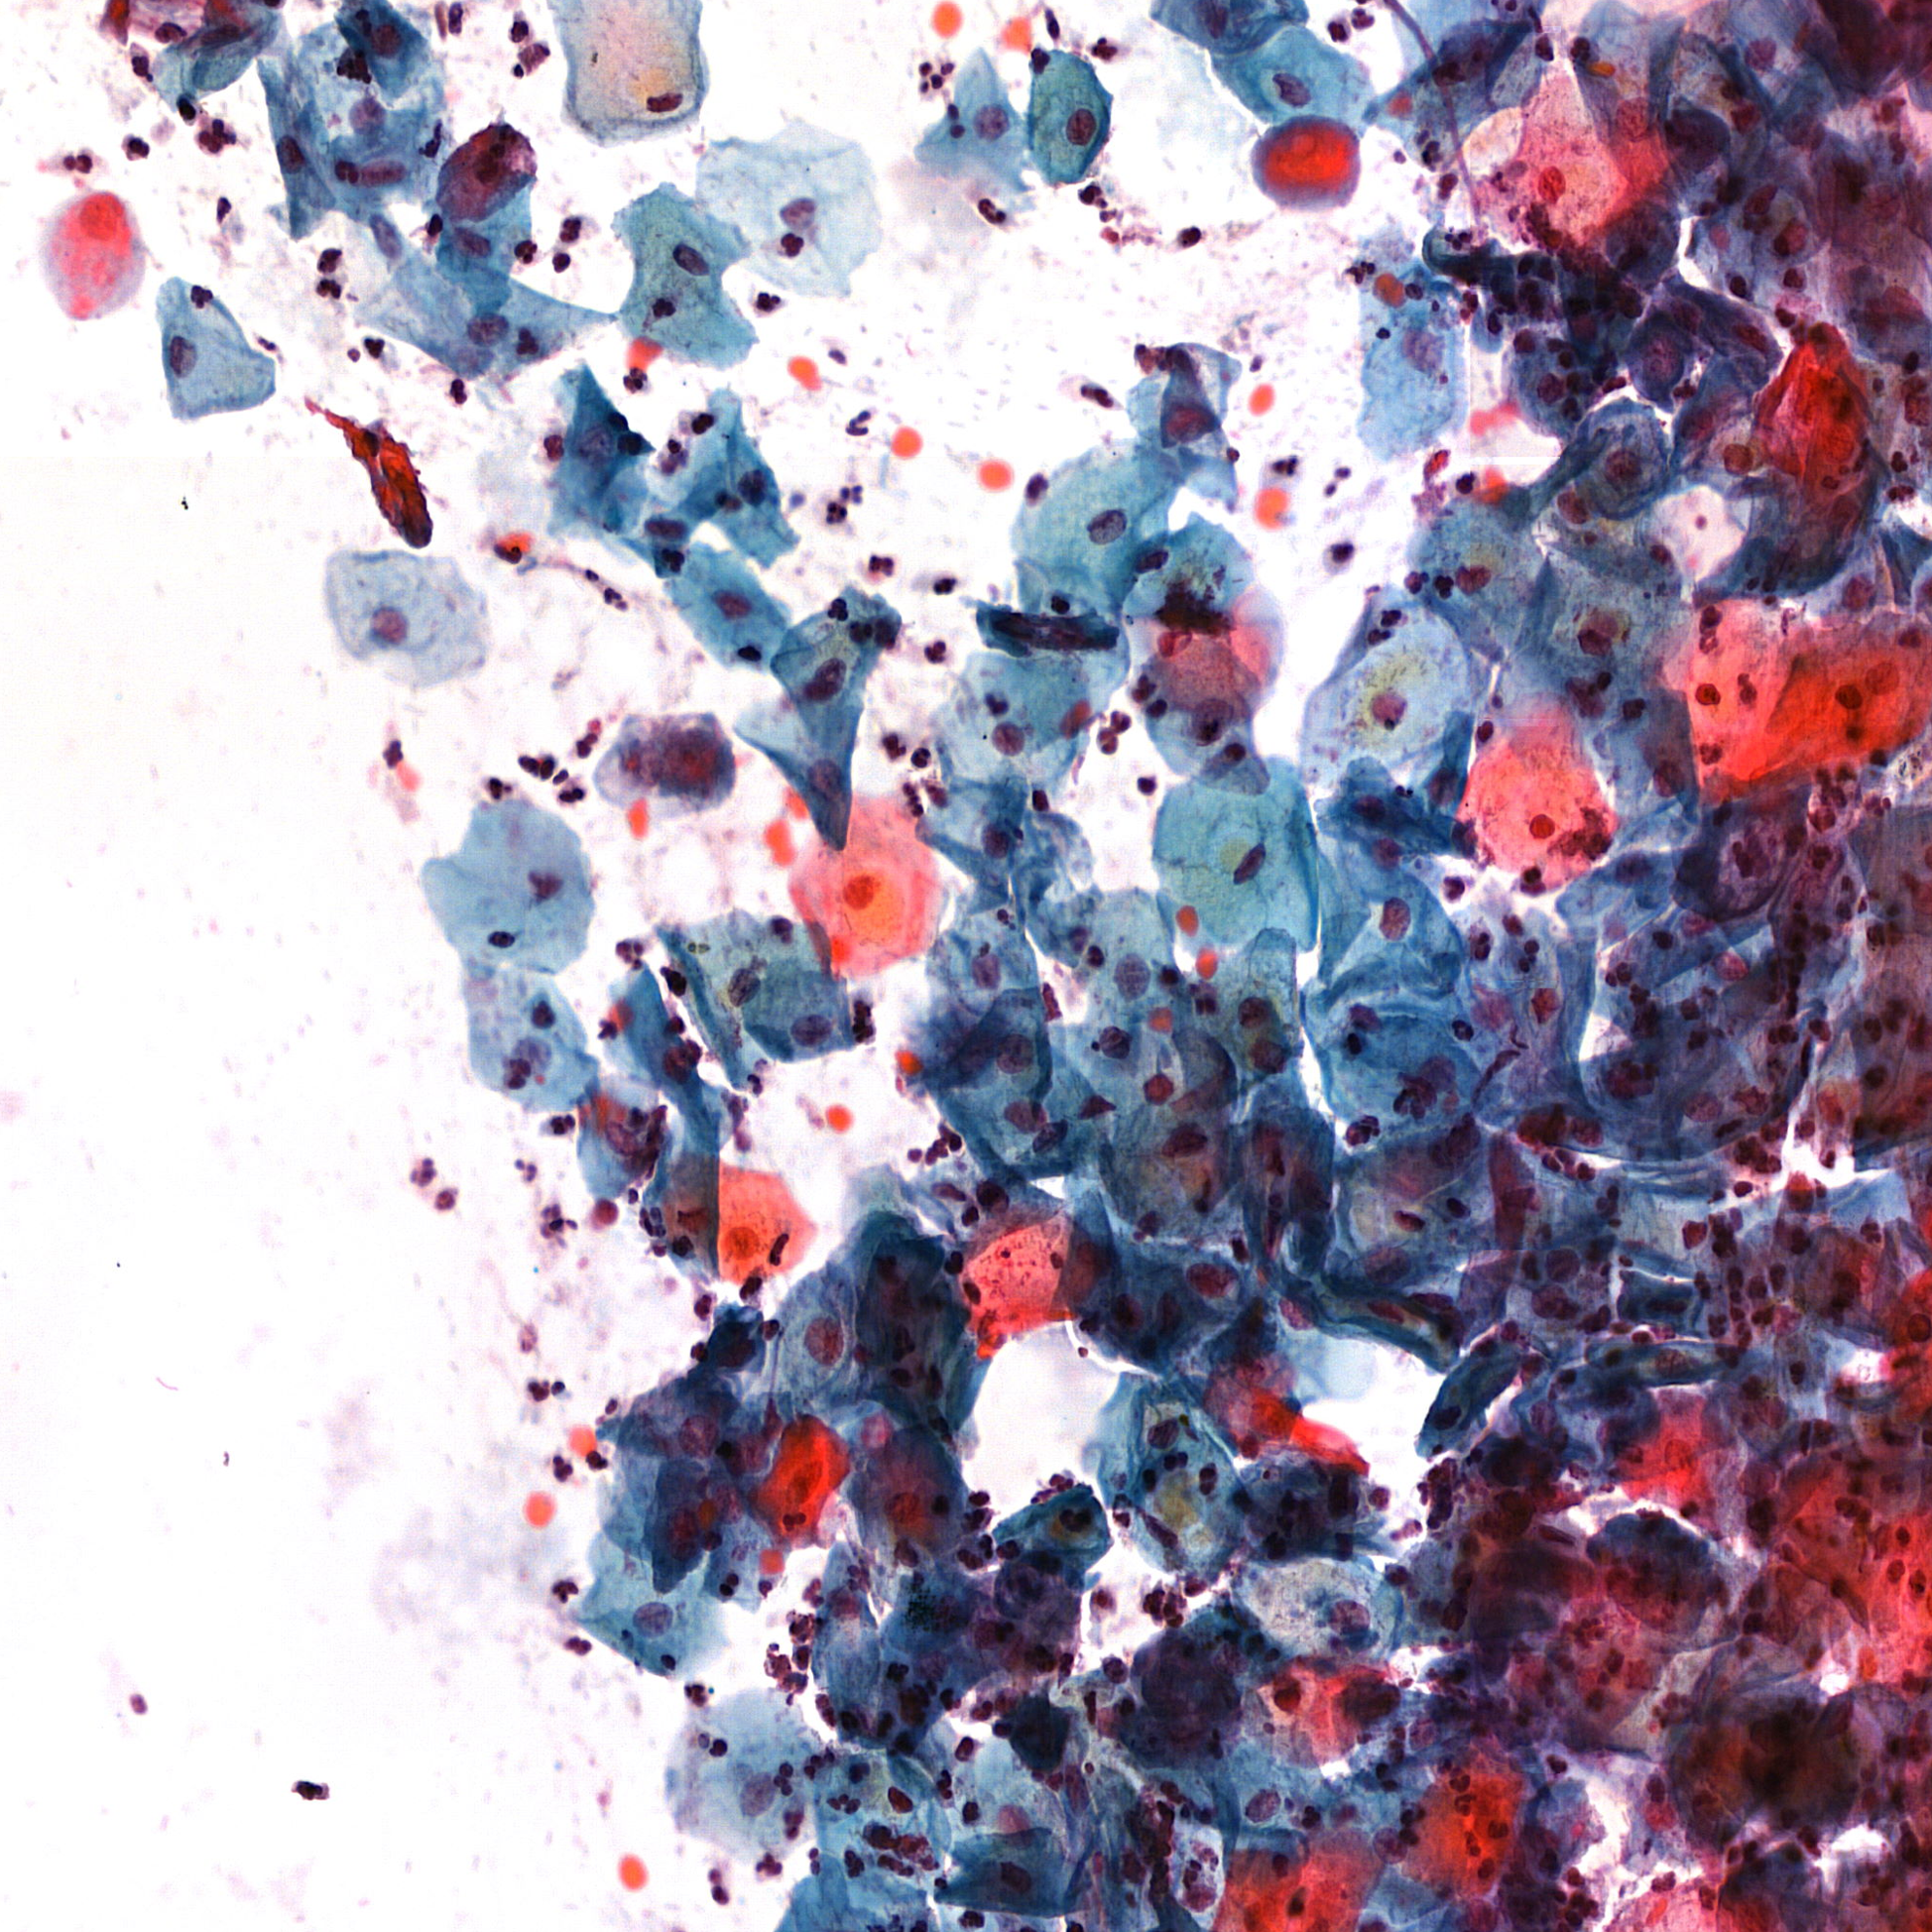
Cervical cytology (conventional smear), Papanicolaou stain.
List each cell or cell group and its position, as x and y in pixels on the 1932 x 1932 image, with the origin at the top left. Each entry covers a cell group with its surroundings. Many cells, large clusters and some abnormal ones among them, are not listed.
- x=1449, y=5: normal, NILM
- x=1054, y=104: normal, NILM
- x=215, y=353: normal, NILM
- x=1410, y=354: normal, NILM
- x=1417, y=645: normal, NILM
- x=511, y=947: normal, NILM
- x=769, y=992: abnormal cells (epithelial cell abnormality)
- x=985, y=1008: abnormal cells (epithelial cell abnormality)
- x=881, y=1336: abnormal cells (epithelial cell abnormality)
- x=678, y=1526: abnormal cells (epithelial cell abnormality)
- x=758, y=1766: normal, NILM